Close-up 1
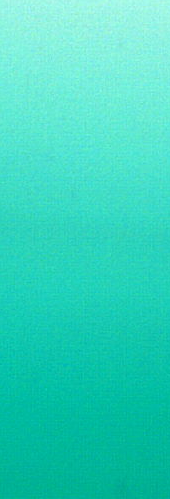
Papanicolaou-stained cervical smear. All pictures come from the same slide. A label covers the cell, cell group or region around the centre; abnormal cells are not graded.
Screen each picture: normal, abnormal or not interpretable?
Seen here: not suitable for evaluation.
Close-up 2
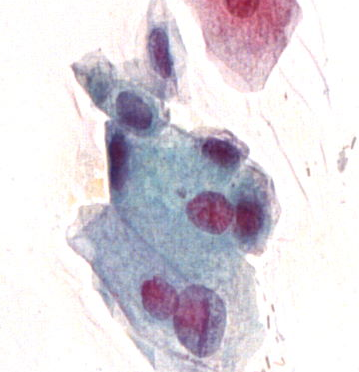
Interpretation: abnormal epithelial cells.
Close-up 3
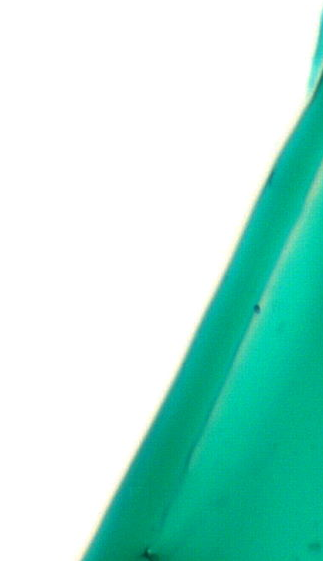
Not suitable for evaluation.